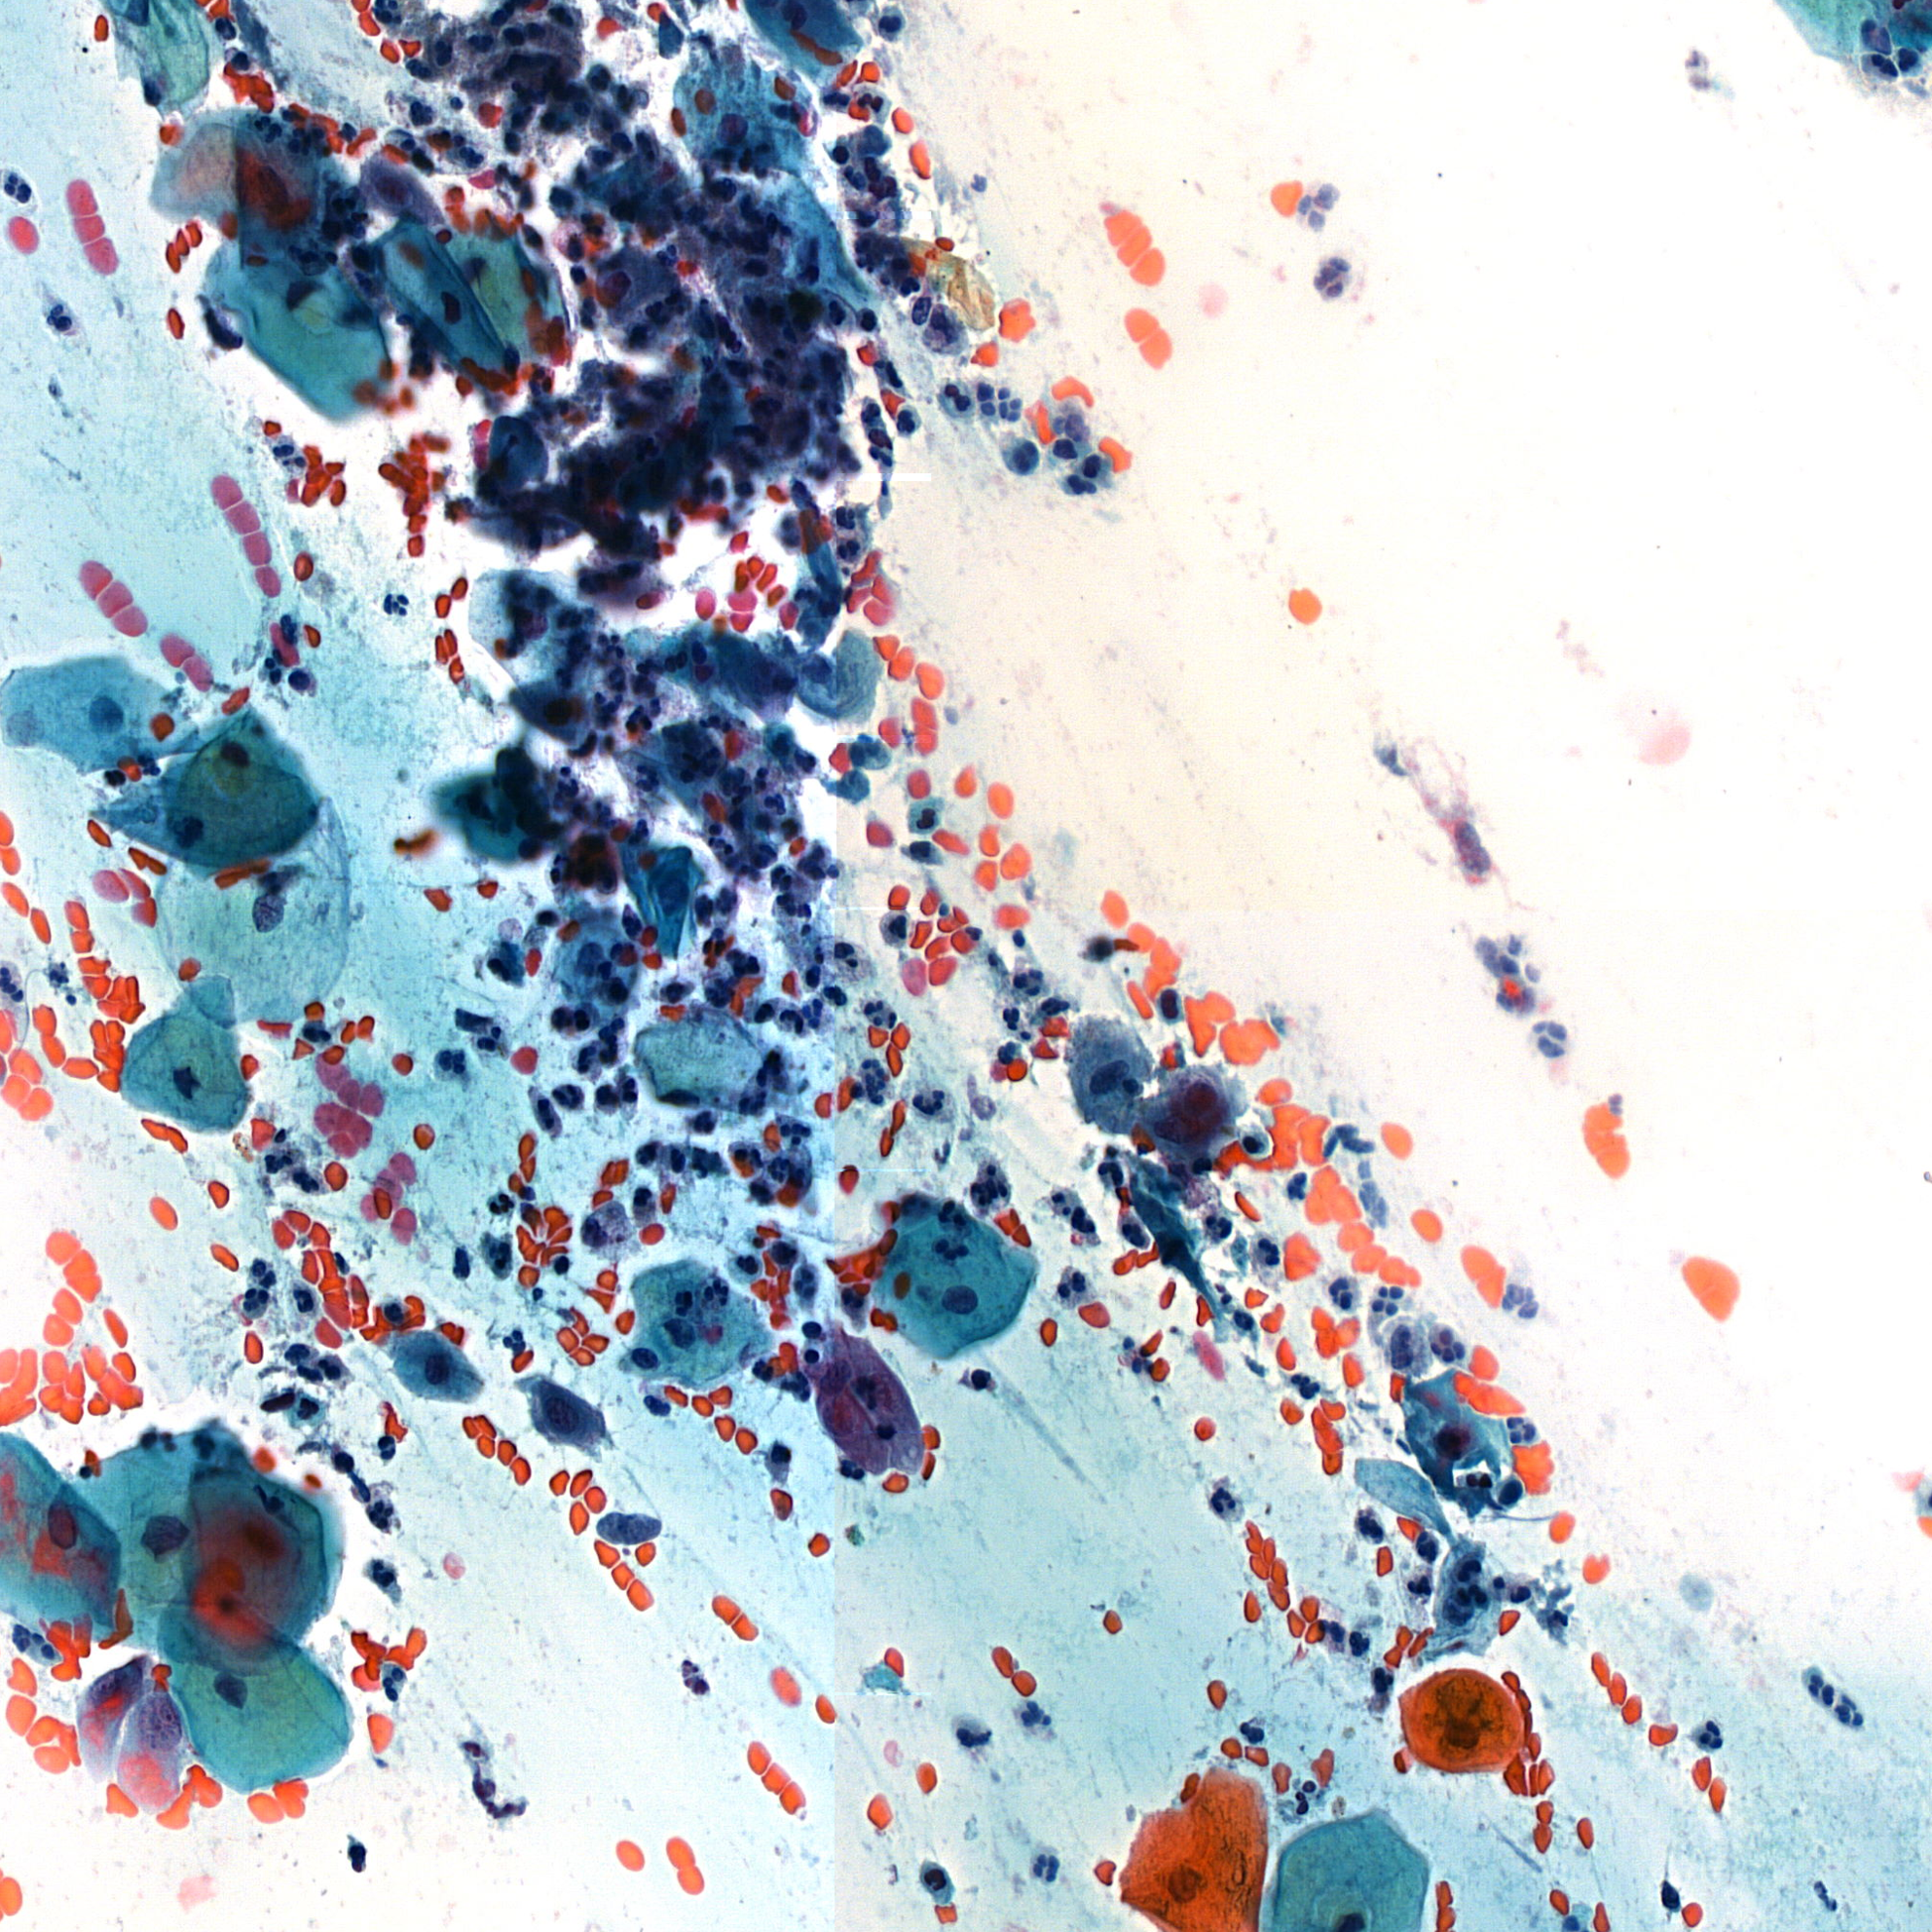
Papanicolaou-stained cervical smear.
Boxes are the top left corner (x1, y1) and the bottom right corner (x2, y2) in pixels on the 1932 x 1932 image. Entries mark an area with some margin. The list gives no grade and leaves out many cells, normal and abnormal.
Normal, NILM at x1=0, y1=565, x2=247, y2=857
Abnormal epithelial cells at x1=977, y1=925, x2=1243, y2=1225